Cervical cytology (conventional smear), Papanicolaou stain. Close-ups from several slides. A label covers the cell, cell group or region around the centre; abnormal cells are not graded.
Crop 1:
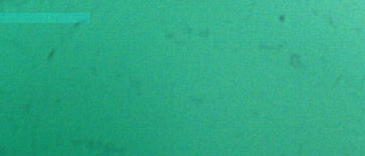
Unsuitable for assessment.
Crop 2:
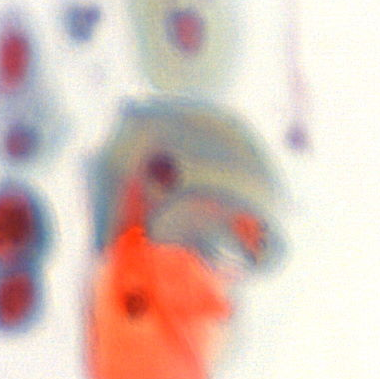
Seen here: unsuitable for assessment.
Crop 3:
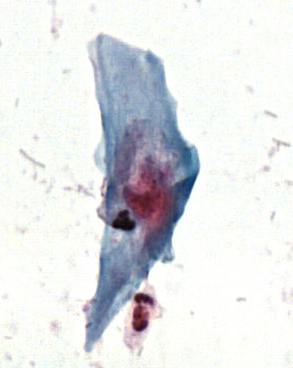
Read as negative for intraepithelial lesion or malignancy (NILM).
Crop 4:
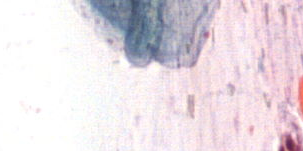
Classified as unsuitable for assessment.
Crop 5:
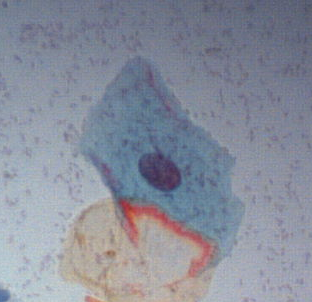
Seen here: negative for intraepithelial lesion or malignancy (NILM).